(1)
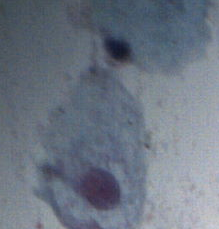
Digitized Pap smear, conventional preparation.
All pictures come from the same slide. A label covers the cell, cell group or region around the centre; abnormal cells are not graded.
Interpretation: not interpretable.
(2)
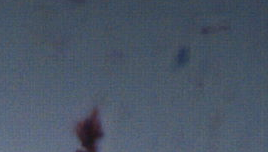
Seen here: not interpretable.
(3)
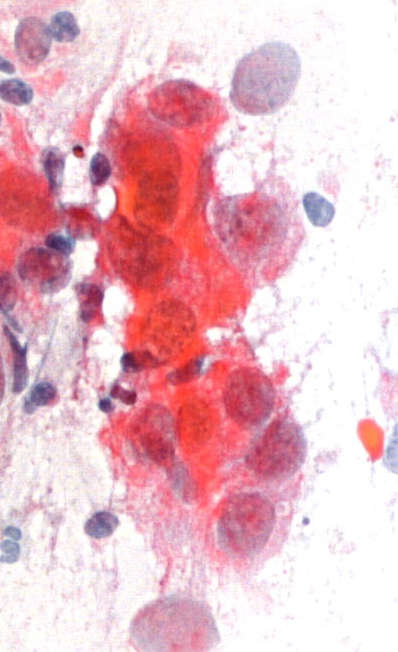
Interpretation: abnormal cells (epithelial cell abnormality).
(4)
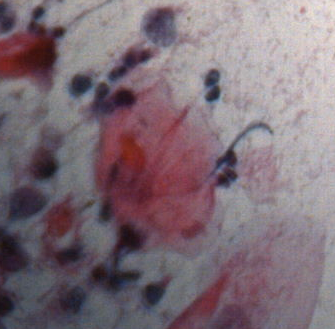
Classified as not interpretable.
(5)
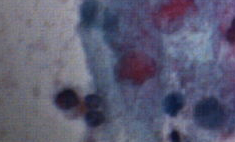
Seen here: not interpretable.
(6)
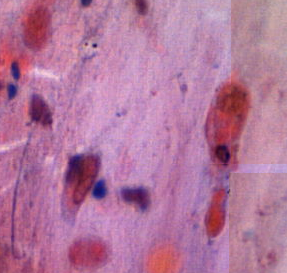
Not interpretable.